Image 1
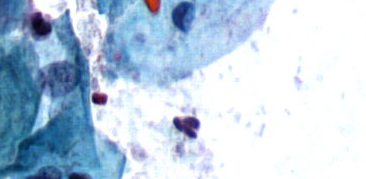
Digitized Pap smear, conventional preparation.
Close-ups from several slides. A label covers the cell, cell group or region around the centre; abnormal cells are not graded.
{"screening_result": "abnormal cells (epithelial cell abnormality)"}
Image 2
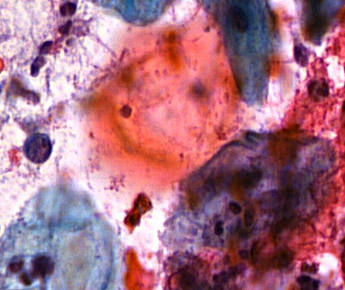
{"screening_result": "not interpretable"}
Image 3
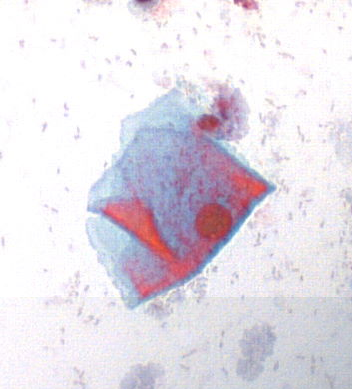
{"screening_result": "normal cells (NILM)"}
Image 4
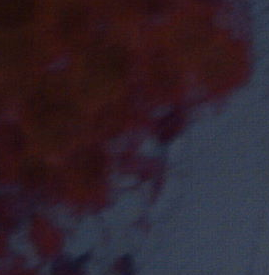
{"screening_result": "not interpretable"}
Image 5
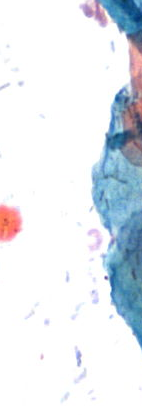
{"screening_result": "not interpretable"}
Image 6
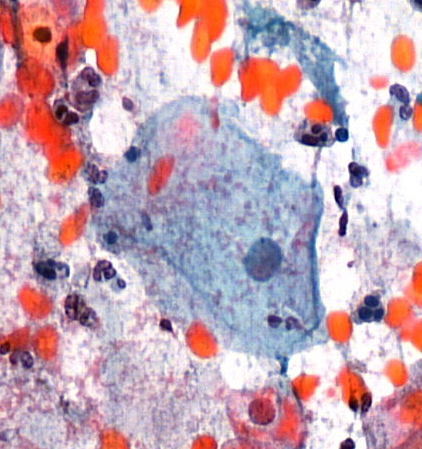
{"screening_result": "normal cells (NILM)"}
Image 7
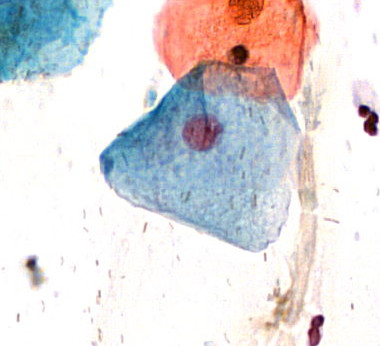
{"screening_result": "normal cells (NILM)"}
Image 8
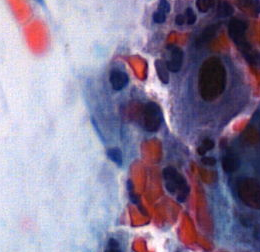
{"screening_result": "abnormal cells (epithelial cell abnormality)"}